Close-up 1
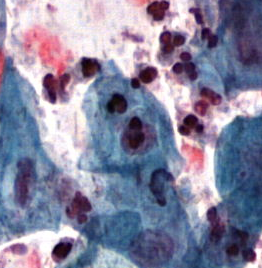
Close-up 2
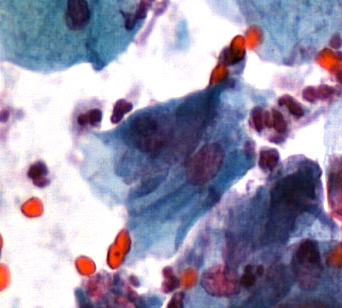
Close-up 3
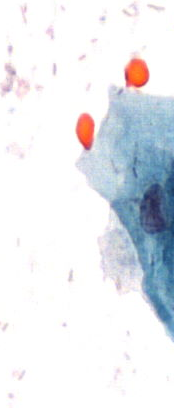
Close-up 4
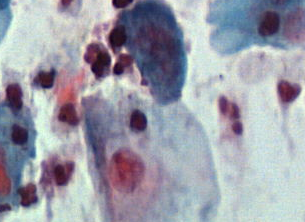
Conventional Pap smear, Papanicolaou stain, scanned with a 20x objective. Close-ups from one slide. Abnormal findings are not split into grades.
{"close-up_1": "normal cells (NILM)", "close-up_2": "abnormal cells (epithelial cell abnormality)", "close-up_3": "abnormal cells (epithelial cell abnormality)", "close-up_4": "not interpretable"}